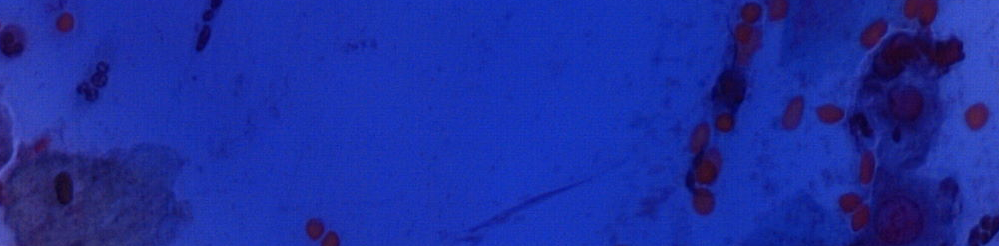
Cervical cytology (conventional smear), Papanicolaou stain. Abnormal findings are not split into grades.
Seen here: not suitable for evaluation.